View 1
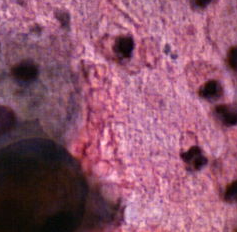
Papanicolaou-stained cervical smear.
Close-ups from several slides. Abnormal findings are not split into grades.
Read as not interpretable.
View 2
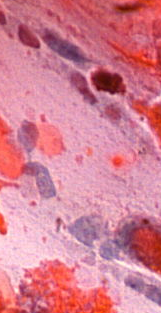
Classified as not interpretable.
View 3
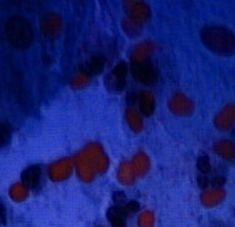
Not interpretable.